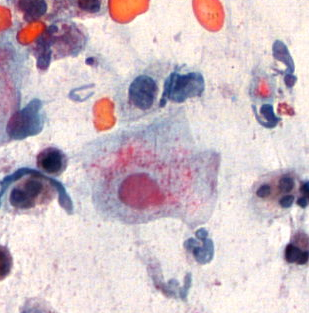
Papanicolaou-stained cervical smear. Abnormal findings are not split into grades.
Screening result: abnormal cells (epithelial cell abnormality)